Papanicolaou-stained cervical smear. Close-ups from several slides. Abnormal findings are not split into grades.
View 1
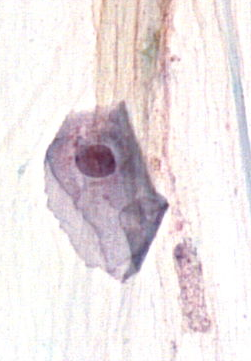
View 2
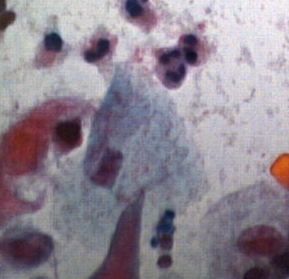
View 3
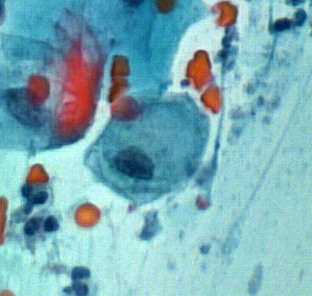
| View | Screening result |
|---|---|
| 1 | abnormal cells (epithelial cell abnormality) |
| 2 | unsuitable for assessment |
| 3 | abnormal cells (epithelial cell abnormality) |